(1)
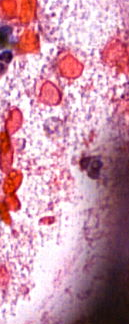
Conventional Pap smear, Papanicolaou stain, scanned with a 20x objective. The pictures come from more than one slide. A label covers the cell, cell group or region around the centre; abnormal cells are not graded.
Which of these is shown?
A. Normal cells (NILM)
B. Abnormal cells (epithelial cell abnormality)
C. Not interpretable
C. Not interpretable
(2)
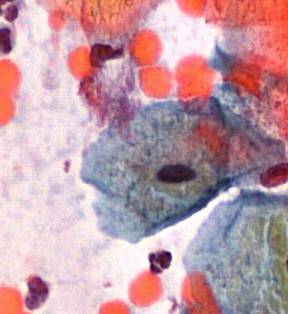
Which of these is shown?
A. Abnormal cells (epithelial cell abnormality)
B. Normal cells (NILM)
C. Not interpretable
B. Normal cells (NILM)